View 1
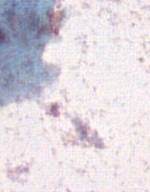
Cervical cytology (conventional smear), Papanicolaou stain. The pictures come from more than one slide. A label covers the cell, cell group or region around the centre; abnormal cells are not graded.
Seen here: not suitable for evaluation.
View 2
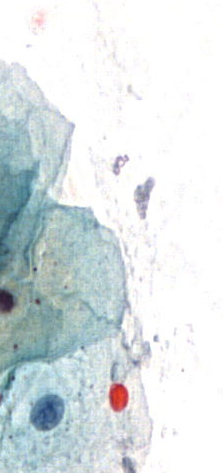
Read as negative for intraepithelial lesion or malignancy (NILM).
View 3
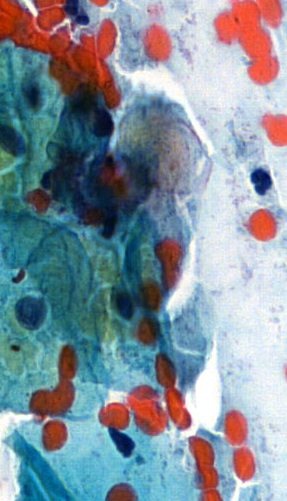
Classified as not suitable for evaluation.
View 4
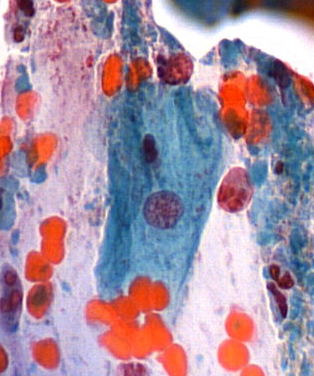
Seen here: abnormal epithelial cells.